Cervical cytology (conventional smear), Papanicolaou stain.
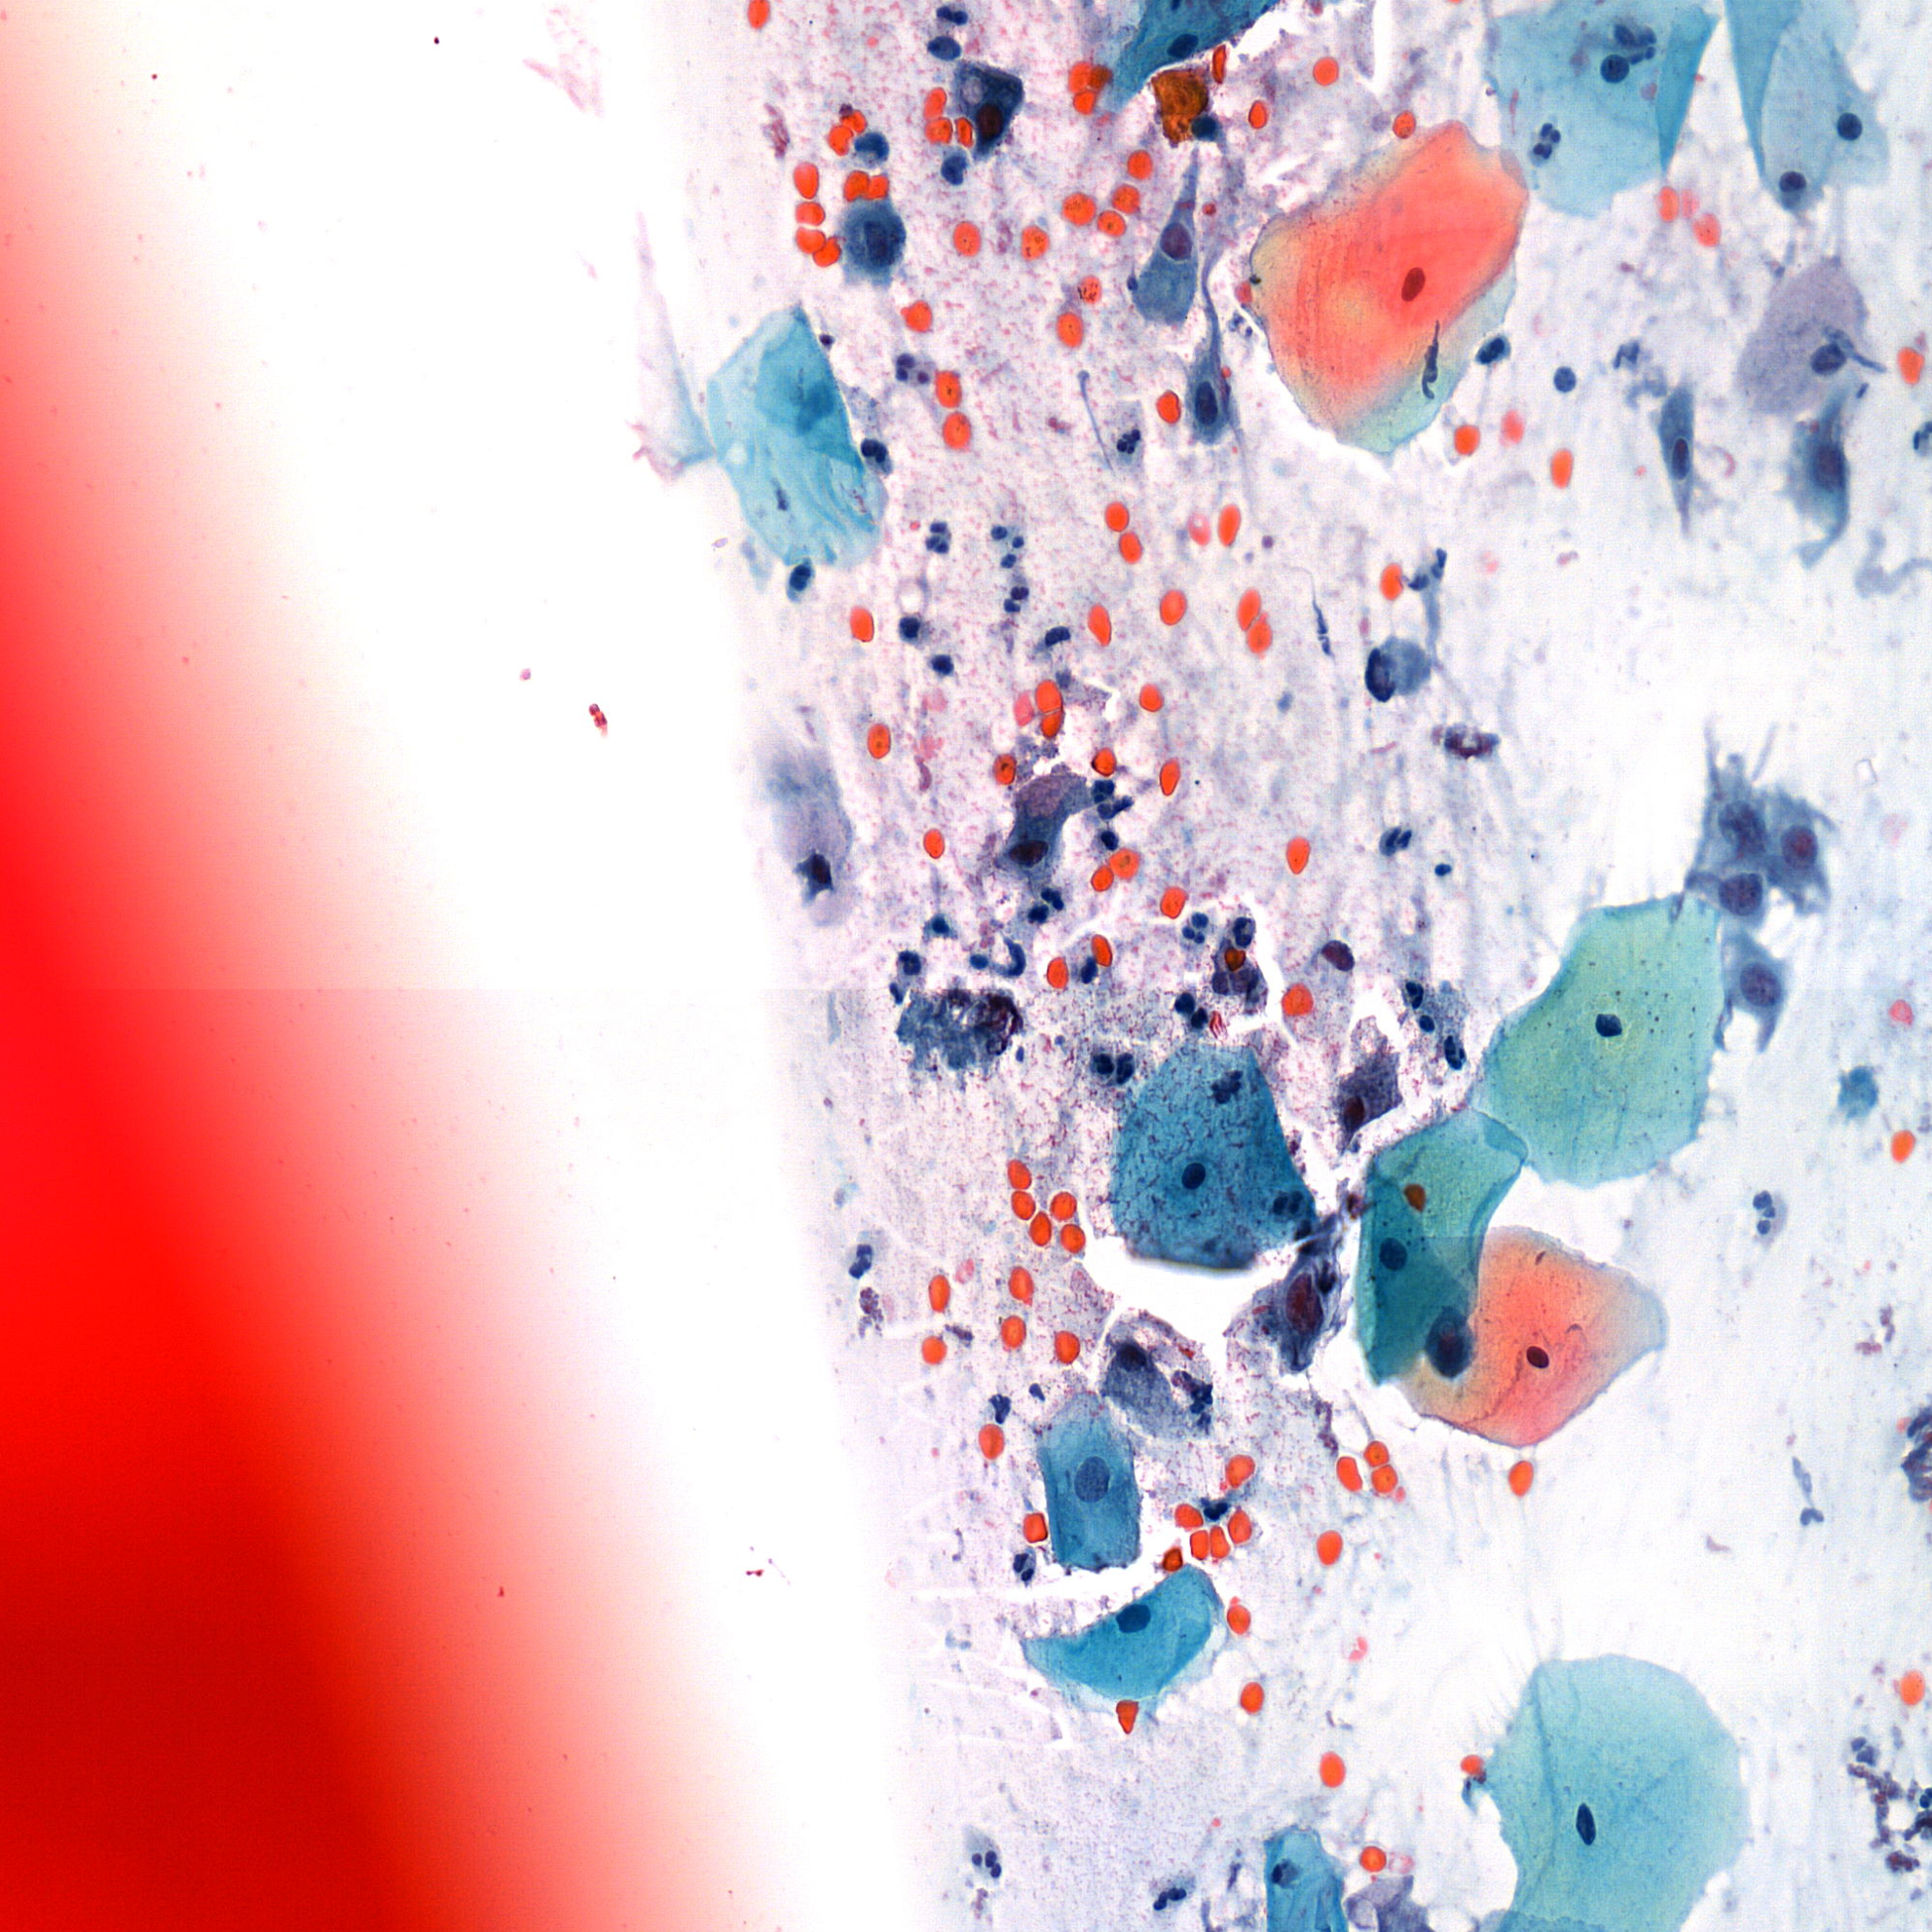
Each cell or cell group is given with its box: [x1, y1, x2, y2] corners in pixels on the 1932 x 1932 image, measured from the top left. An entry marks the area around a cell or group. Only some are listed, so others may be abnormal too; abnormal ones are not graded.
- [965, 0, 1356, 155]: normal cells (NILM)
- [1396, 0, 1791, 289]: normal cells (NILM)
- [1639, 0, 1931, 300]: normal cells (NILM)
- [612, 230, 971, 662]: normal cells (NILM)
- [1701, 305, 1932, 617]: normal cells (NILM)
- [1168, 1213, 1389, 1434]: abnormal epithelial cells